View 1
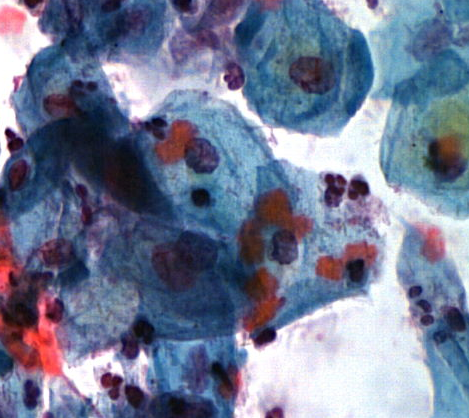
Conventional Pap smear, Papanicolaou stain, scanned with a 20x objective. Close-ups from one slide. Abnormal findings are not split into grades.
Classified as epithelial cell abnormality.
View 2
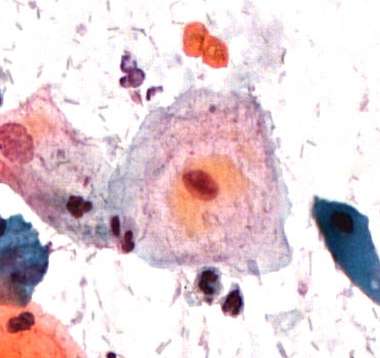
Read as negative for intraepithelial lesion or malignancy (NILM).
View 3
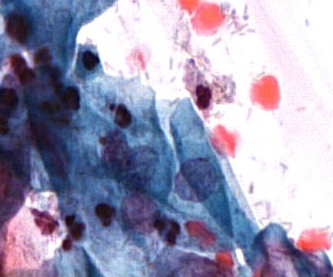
Classified as negative for intraepithelial lesion or malignancy (NILM).
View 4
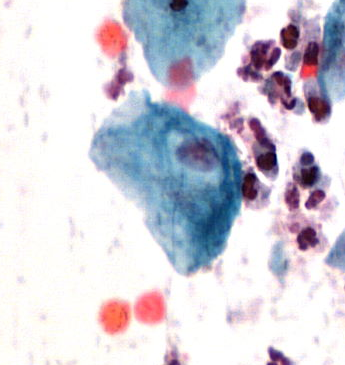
Interpretation: negative for intraepithelial lesion or malignancy (NILM).
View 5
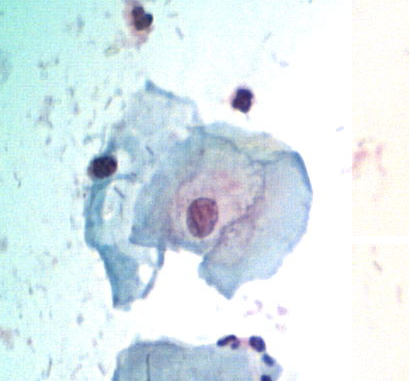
Seen here: negative for intraepithelial lesion or malignancy (NILM).
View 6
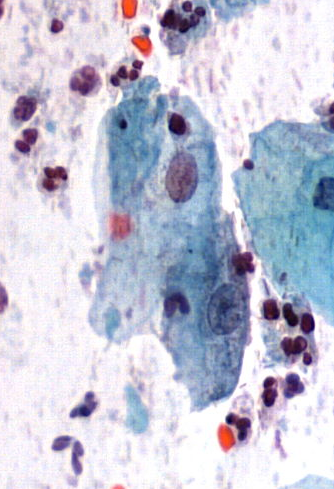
Read as negative for intraepithelial lesion or malignancy (NILM).
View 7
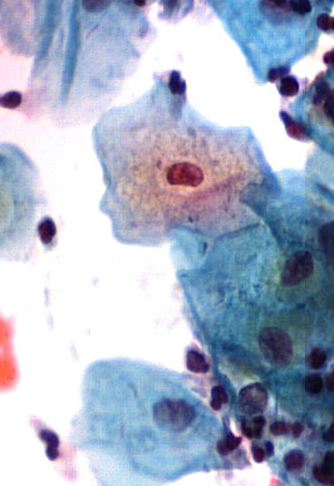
Negative for intraepithelial lesion or malignancy (NILM).
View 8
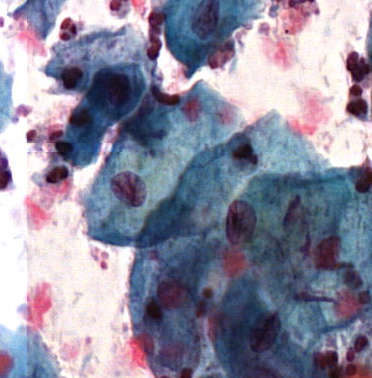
Interpretation: negative for intraepithelial lesion or malignancy (NILM).